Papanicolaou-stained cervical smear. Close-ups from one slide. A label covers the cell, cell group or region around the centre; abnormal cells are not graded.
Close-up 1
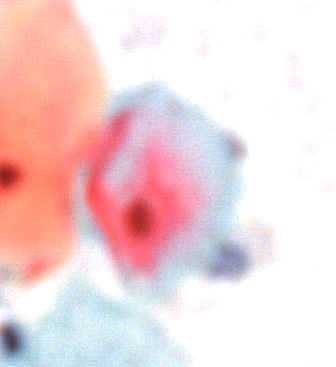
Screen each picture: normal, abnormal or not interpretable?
Seen here: not interpretable.
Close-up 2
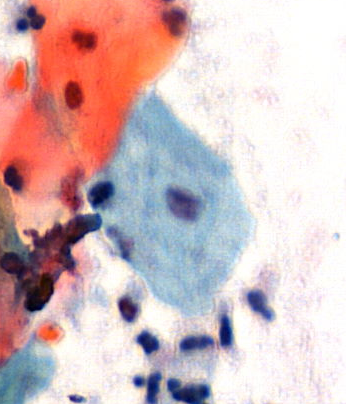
Seen here: not interpretable.
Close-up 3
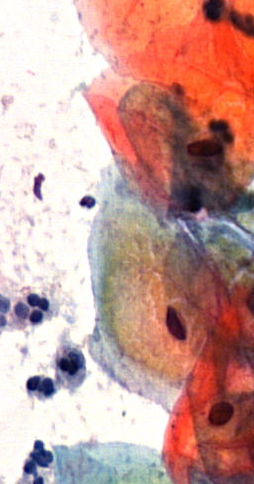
Normal, NILM.
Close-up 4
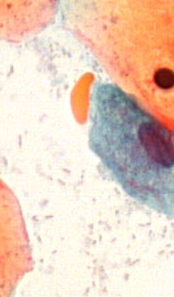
Classified as normal, NILM.
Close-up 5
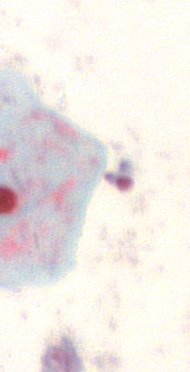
Seen here: not interpretable.
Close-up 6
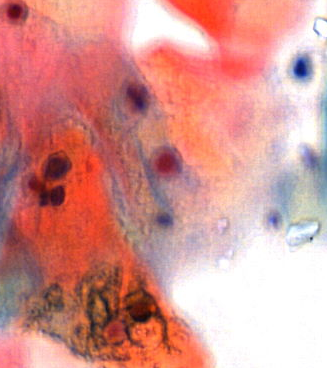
Read as not interpretable.
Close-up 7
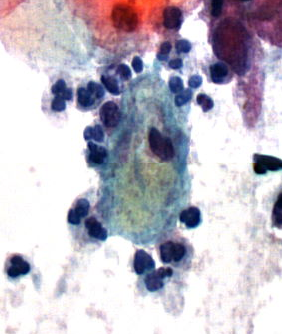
Seen here: normal, NILM.
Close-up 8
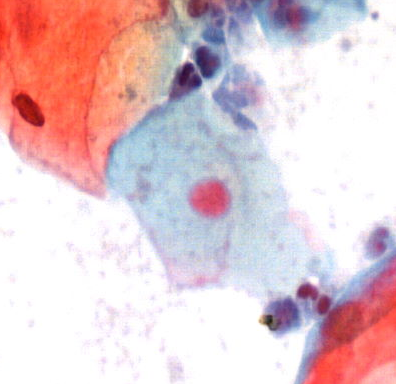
Read as normal, NILM.